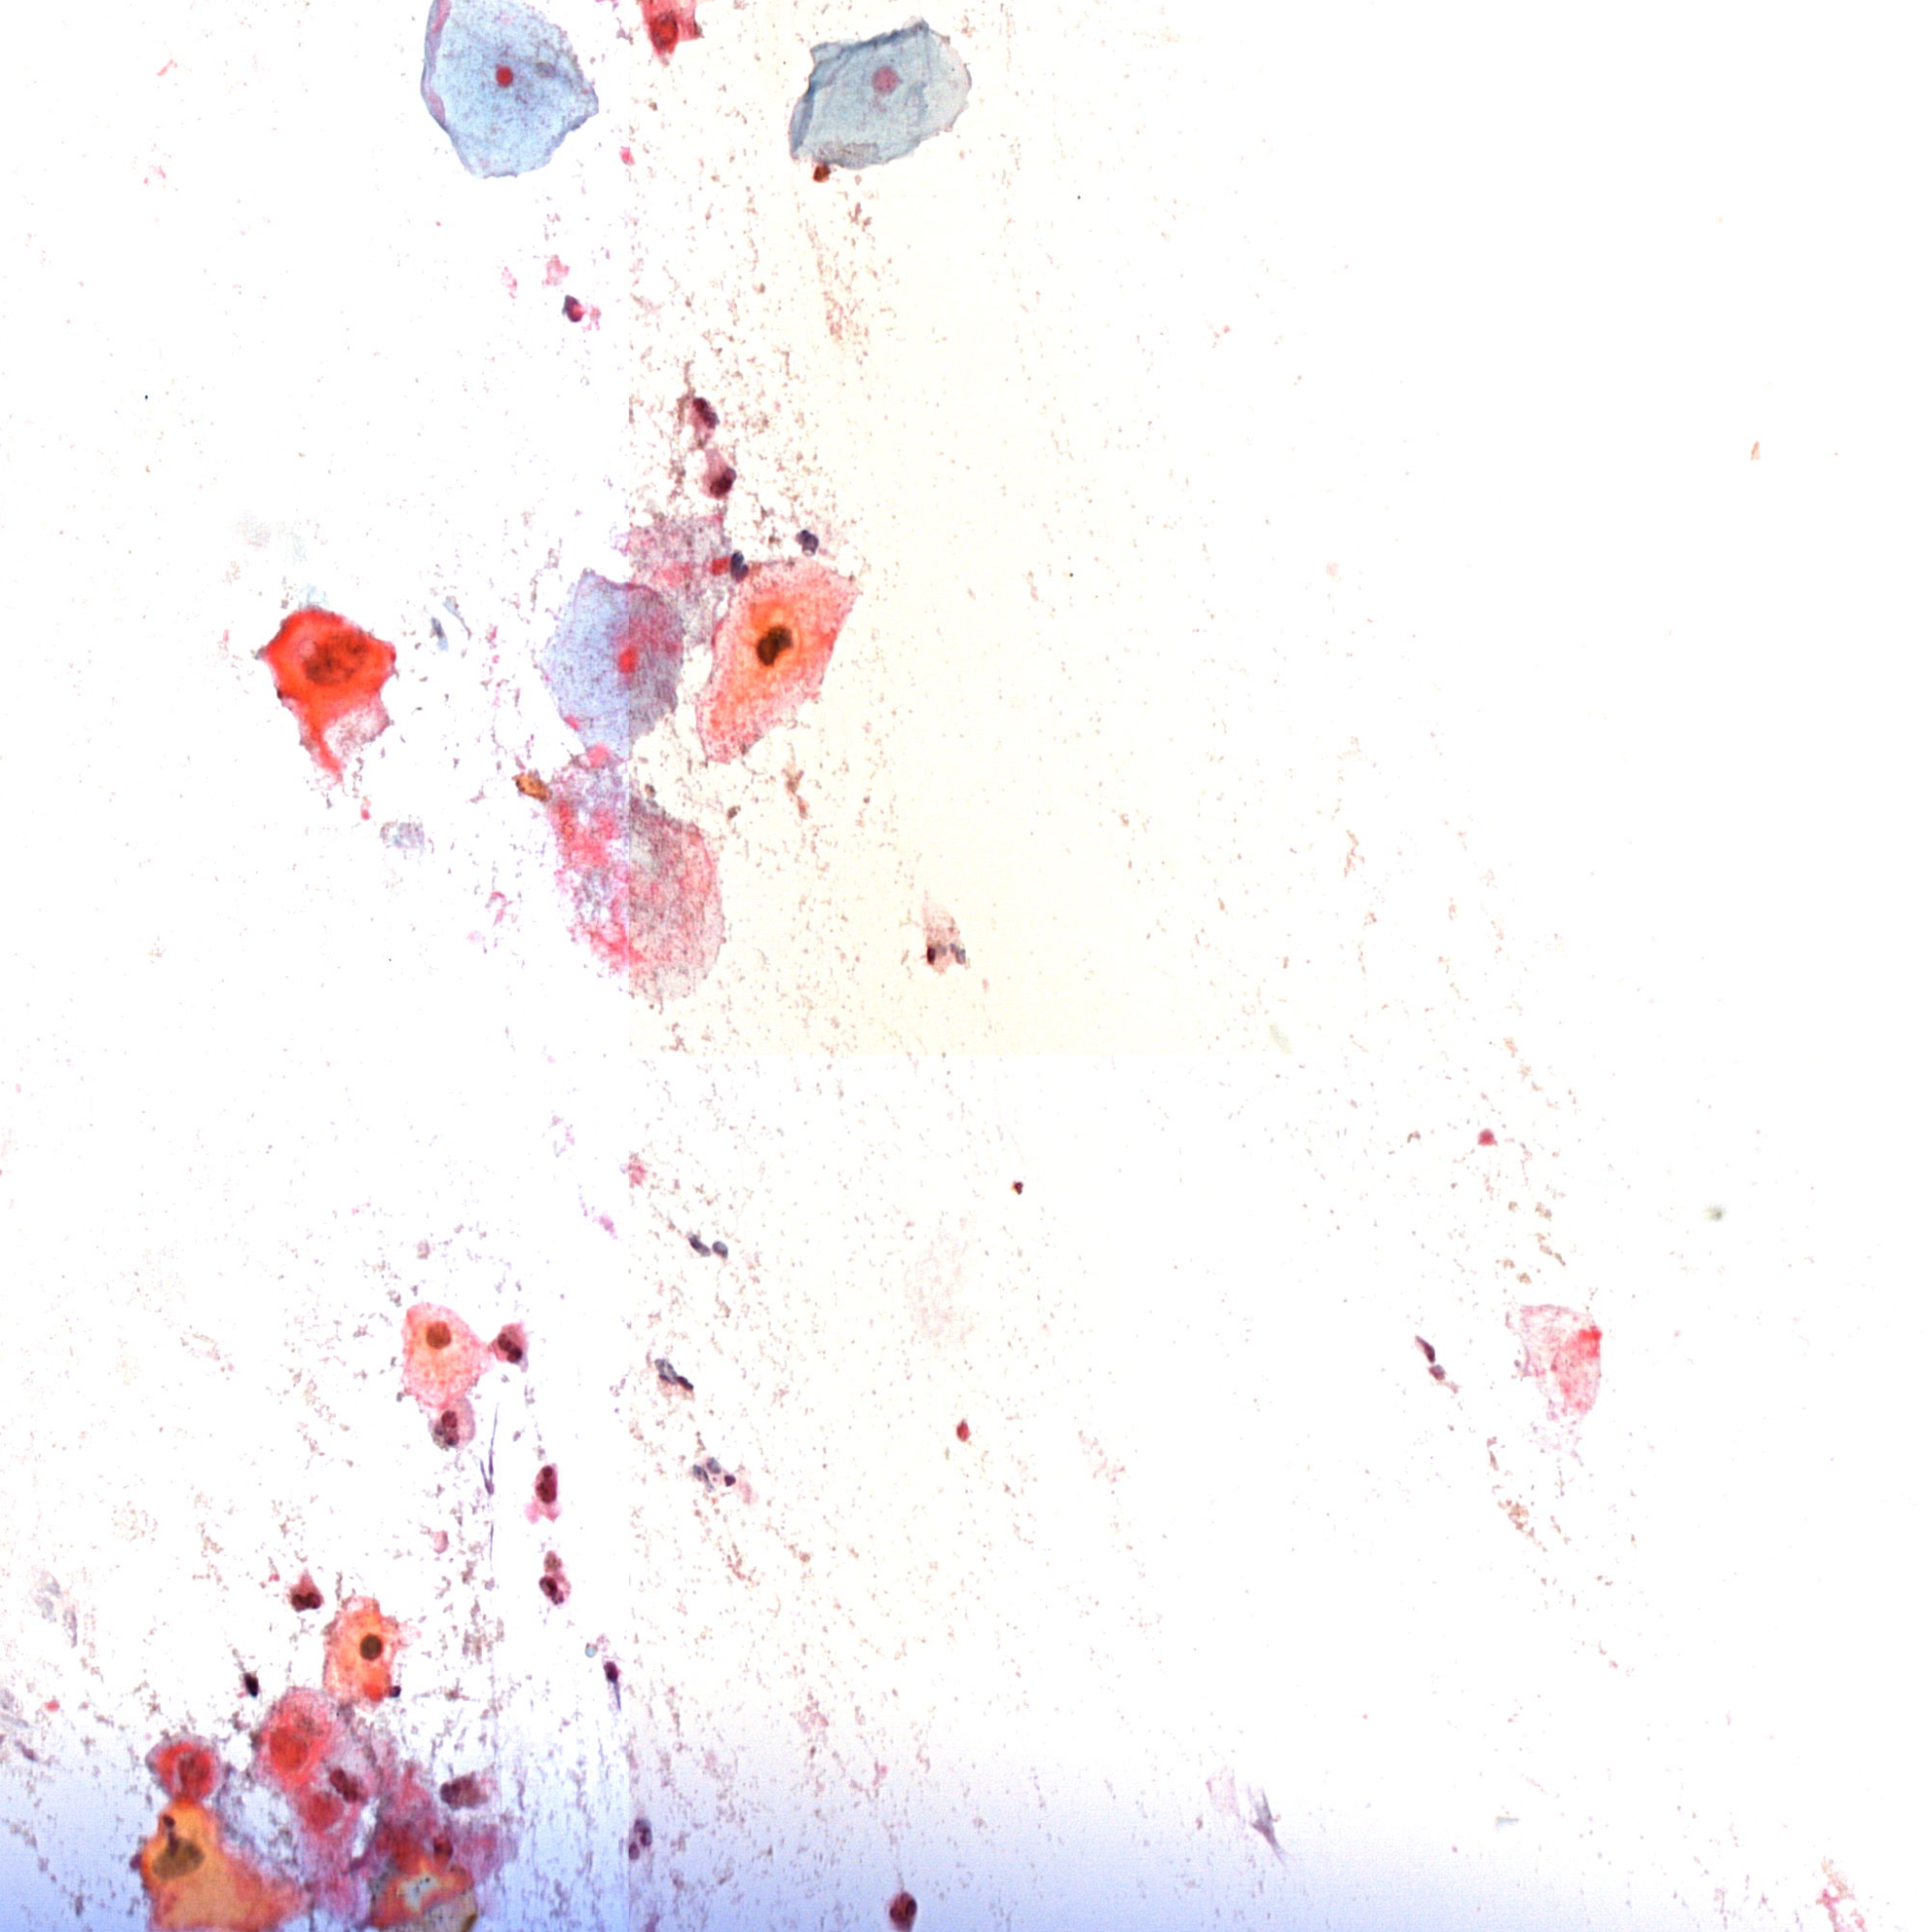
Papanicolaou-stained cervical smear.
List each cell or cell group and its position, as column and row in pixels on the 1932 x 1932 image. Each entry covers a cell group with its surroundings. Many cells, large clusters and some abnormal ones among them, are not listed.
Abnormal epithelial cells: column 331, row 680
No epithelial abnormality (NILM): column 864, row 94; column 506, row 104; column 777, row 660; column 446, row 1370; column 369, row 1646
Not suitable for evaluation: column 642, row 892; column 550, row 1904